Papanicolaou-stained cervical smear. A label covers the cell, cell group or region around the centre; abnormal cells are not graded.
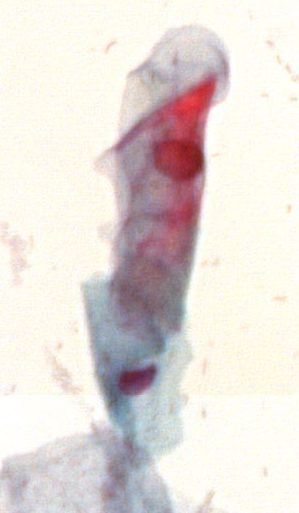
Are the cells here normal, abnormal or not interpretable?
Seen here: not suitable for evaluation.